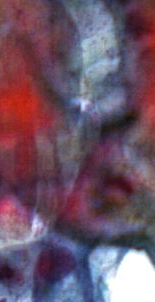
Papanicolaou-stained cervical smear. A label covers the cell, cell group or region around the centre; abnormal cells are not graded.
Classified as not suitable for evaluation.